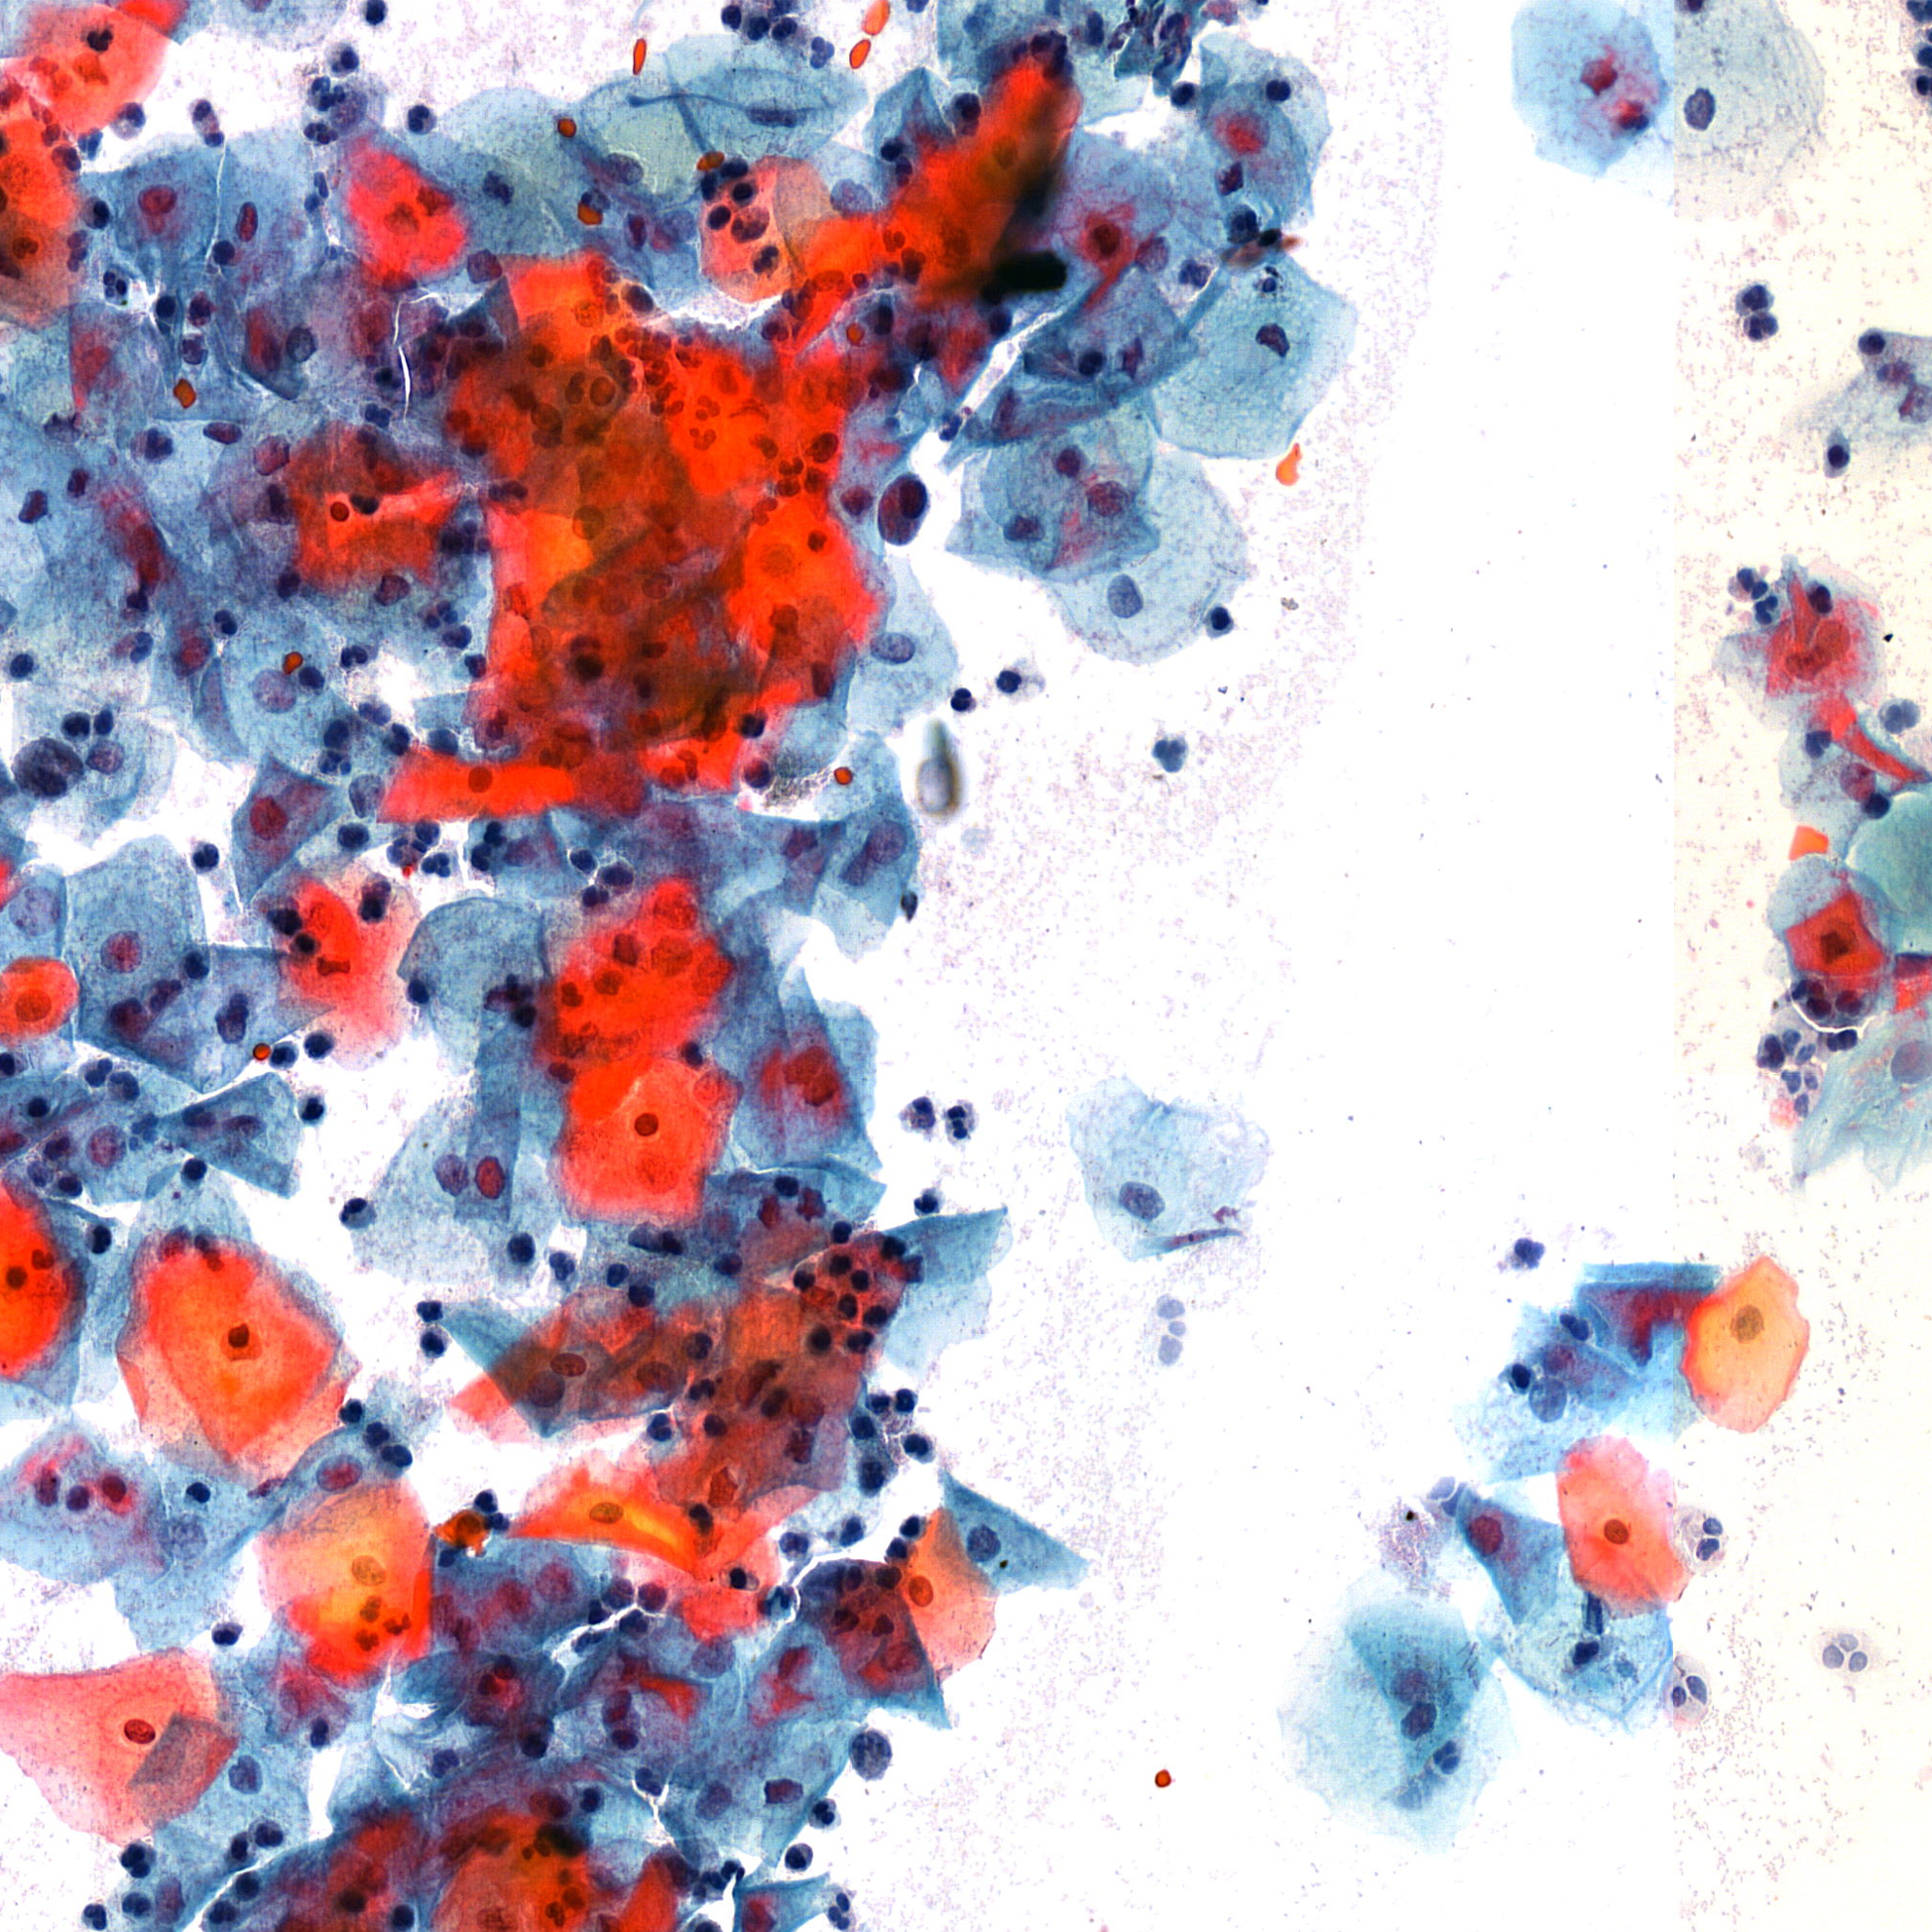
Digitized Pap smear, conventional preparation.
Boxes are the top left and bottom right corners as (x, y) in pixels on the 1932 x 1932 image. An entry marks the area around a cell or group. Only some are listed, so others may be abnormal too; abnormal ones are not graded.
1. Abnormal epithelial cells: (0, 709), (120, 970)
2. No epithelial abnormality (NILM): (429, 790), (833, 1302)